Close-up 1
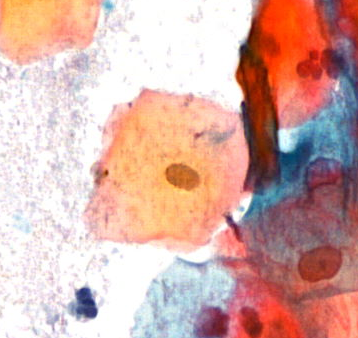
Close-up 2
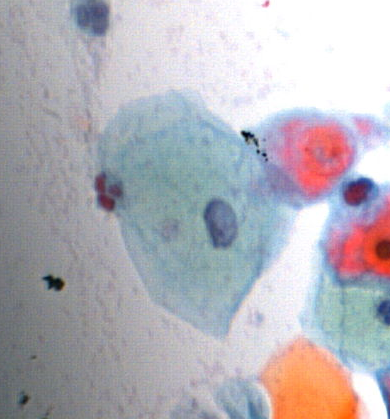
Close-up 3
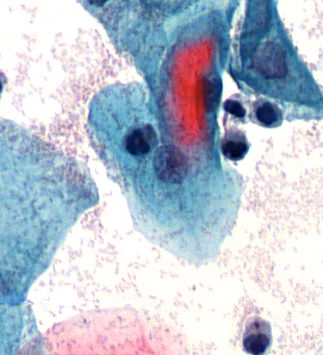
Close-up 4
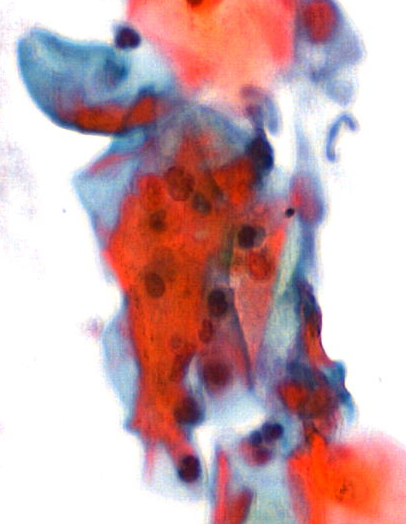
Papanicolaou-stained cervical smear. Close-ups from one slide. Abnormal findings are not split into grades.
Close-up 1: normal cells (NILM)
Close-up 2: normal cells (NILM)
Close-up 3: abnormal epithelial cells
Close-up 4: normal cells (NILM)